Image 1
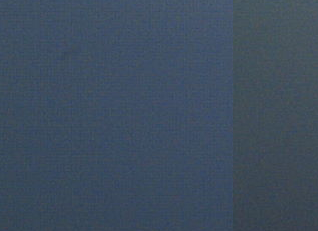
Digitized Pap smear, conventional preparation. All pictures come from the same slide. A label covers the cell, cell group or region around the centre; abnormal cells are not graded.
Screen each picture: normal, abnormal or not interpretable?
Unsuitable for assessment.
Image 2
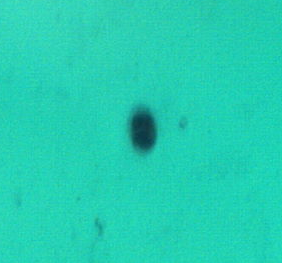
Classified as unsuitable for assessment.
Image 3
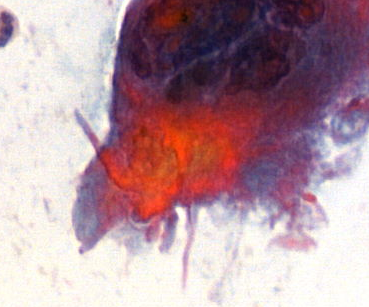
Epithelial cell abnormality.
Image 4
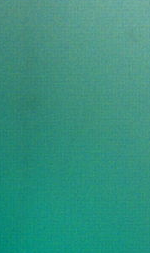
Interpretation: unsuitable for assessment.
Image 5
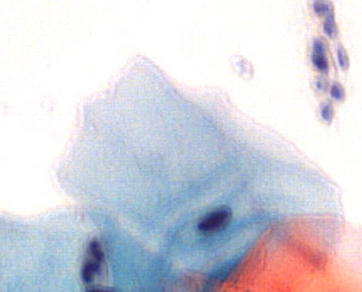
Unsuitable for assessment.